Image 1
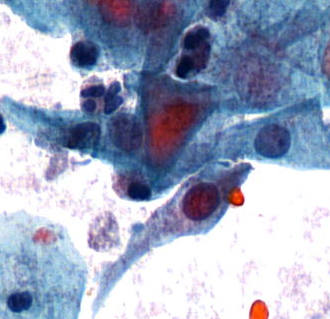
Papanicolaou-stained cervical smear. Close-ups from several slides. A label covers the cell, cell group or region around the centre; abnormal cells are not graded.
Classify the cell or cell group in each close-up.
Seen here: epithelial cell abnormality.
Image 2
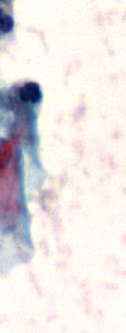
Interpretation: not suitable for evaluation.
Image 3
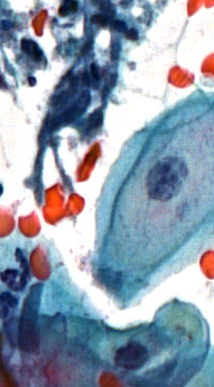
Interpretation: normal cells (NILM).
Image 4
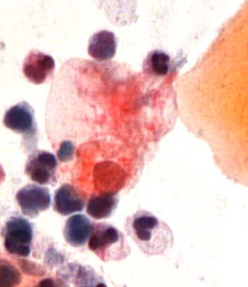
Read as epithelial cell abnormality.